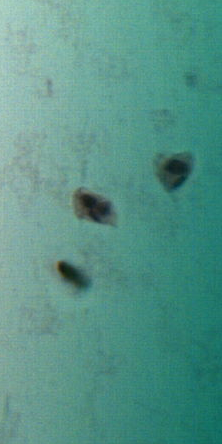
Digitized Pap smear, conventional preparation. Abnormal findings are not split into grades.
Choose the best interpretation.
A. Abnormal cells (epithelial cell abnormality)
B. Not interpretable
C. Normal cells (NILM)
B. Not interpretable